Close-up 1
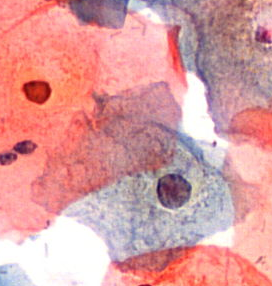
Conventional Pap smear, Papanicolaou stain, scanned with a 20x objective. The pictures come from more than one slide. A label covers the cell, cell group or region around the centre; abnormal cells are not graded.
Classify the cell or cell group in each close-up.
Interpretation: no epithelial abnormality (NILM).
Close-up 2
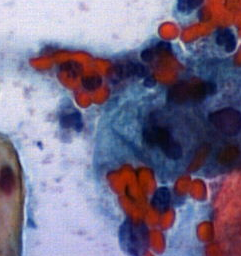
Not interpretable.
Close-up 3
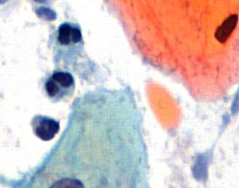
Classified as not interpretable.
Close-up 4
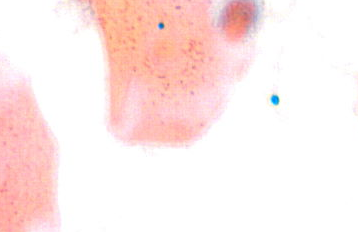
Read as not interpretable.